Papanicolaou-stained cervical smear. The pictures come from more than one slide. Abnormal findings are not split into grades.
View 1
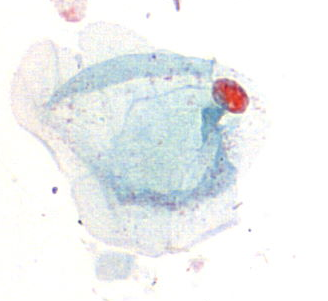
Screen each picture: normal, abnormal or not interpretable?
Interpretation: negative for intraepithelial lesion or malignancy (NILM).
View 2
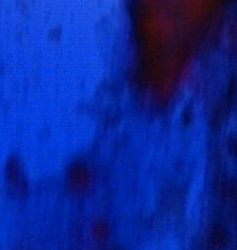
Classified as unsuitable for assessment.
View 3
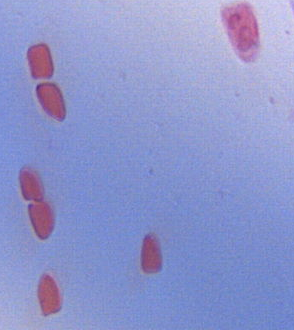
Classified as unsuitable for assessment.
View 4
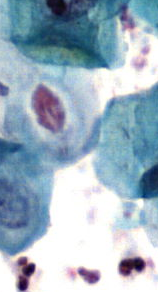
Abnormal cells (epithelial cell abnormality).
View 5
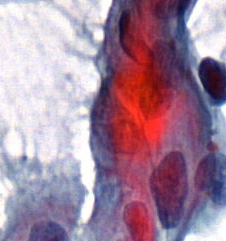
Seen here: abnormal cells (epithelial cell abnormality).